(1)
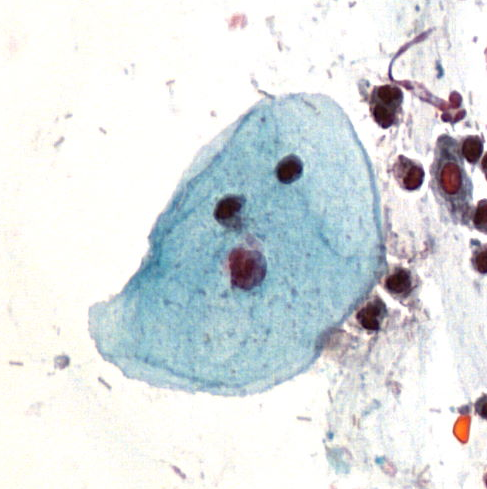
Digitized Pap smear, conventional preparation.
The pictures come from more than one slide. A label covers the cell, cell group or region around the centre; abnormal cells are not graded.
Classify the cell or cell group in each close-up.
Negative for intraepithelial lesion or malignancy (NILM).
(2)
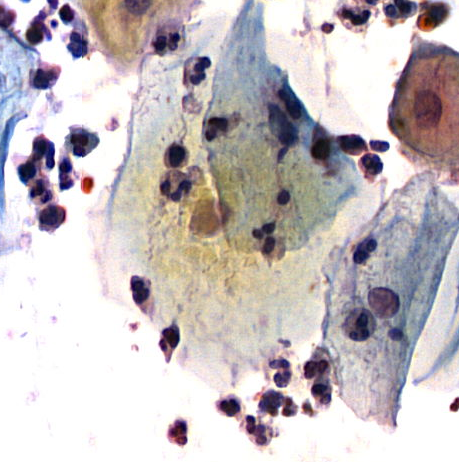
Seen here: negative for intraepithelial lesion or malignancy (NILM).
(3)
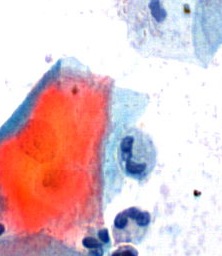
Seen here: negative for intraepithelial lesion or malignancy (NILM).
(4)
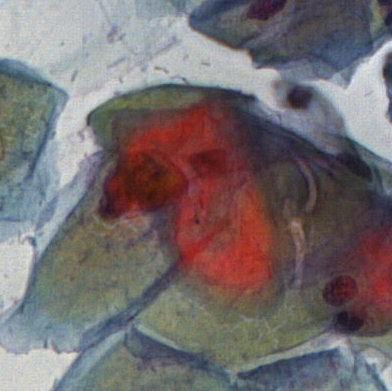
Interpretation: negative for intraepithelial lesion or malignancy (NILM).
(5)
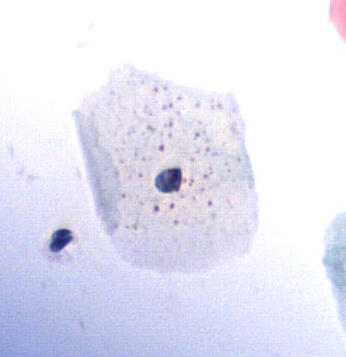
Classified as negative for intraepithelial lesion or malignancy (NILM).
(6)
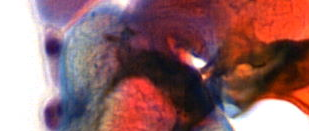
Classified as not suitable for evaluation.